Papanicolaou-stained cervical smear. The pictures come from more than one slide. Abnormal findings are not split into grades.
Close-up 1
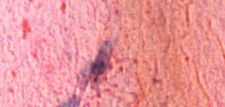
Screening result: not suitable for evaluation
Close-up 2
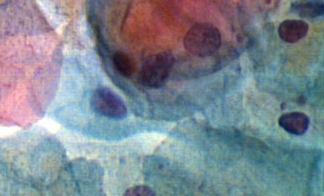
Screening result: normal, NILM